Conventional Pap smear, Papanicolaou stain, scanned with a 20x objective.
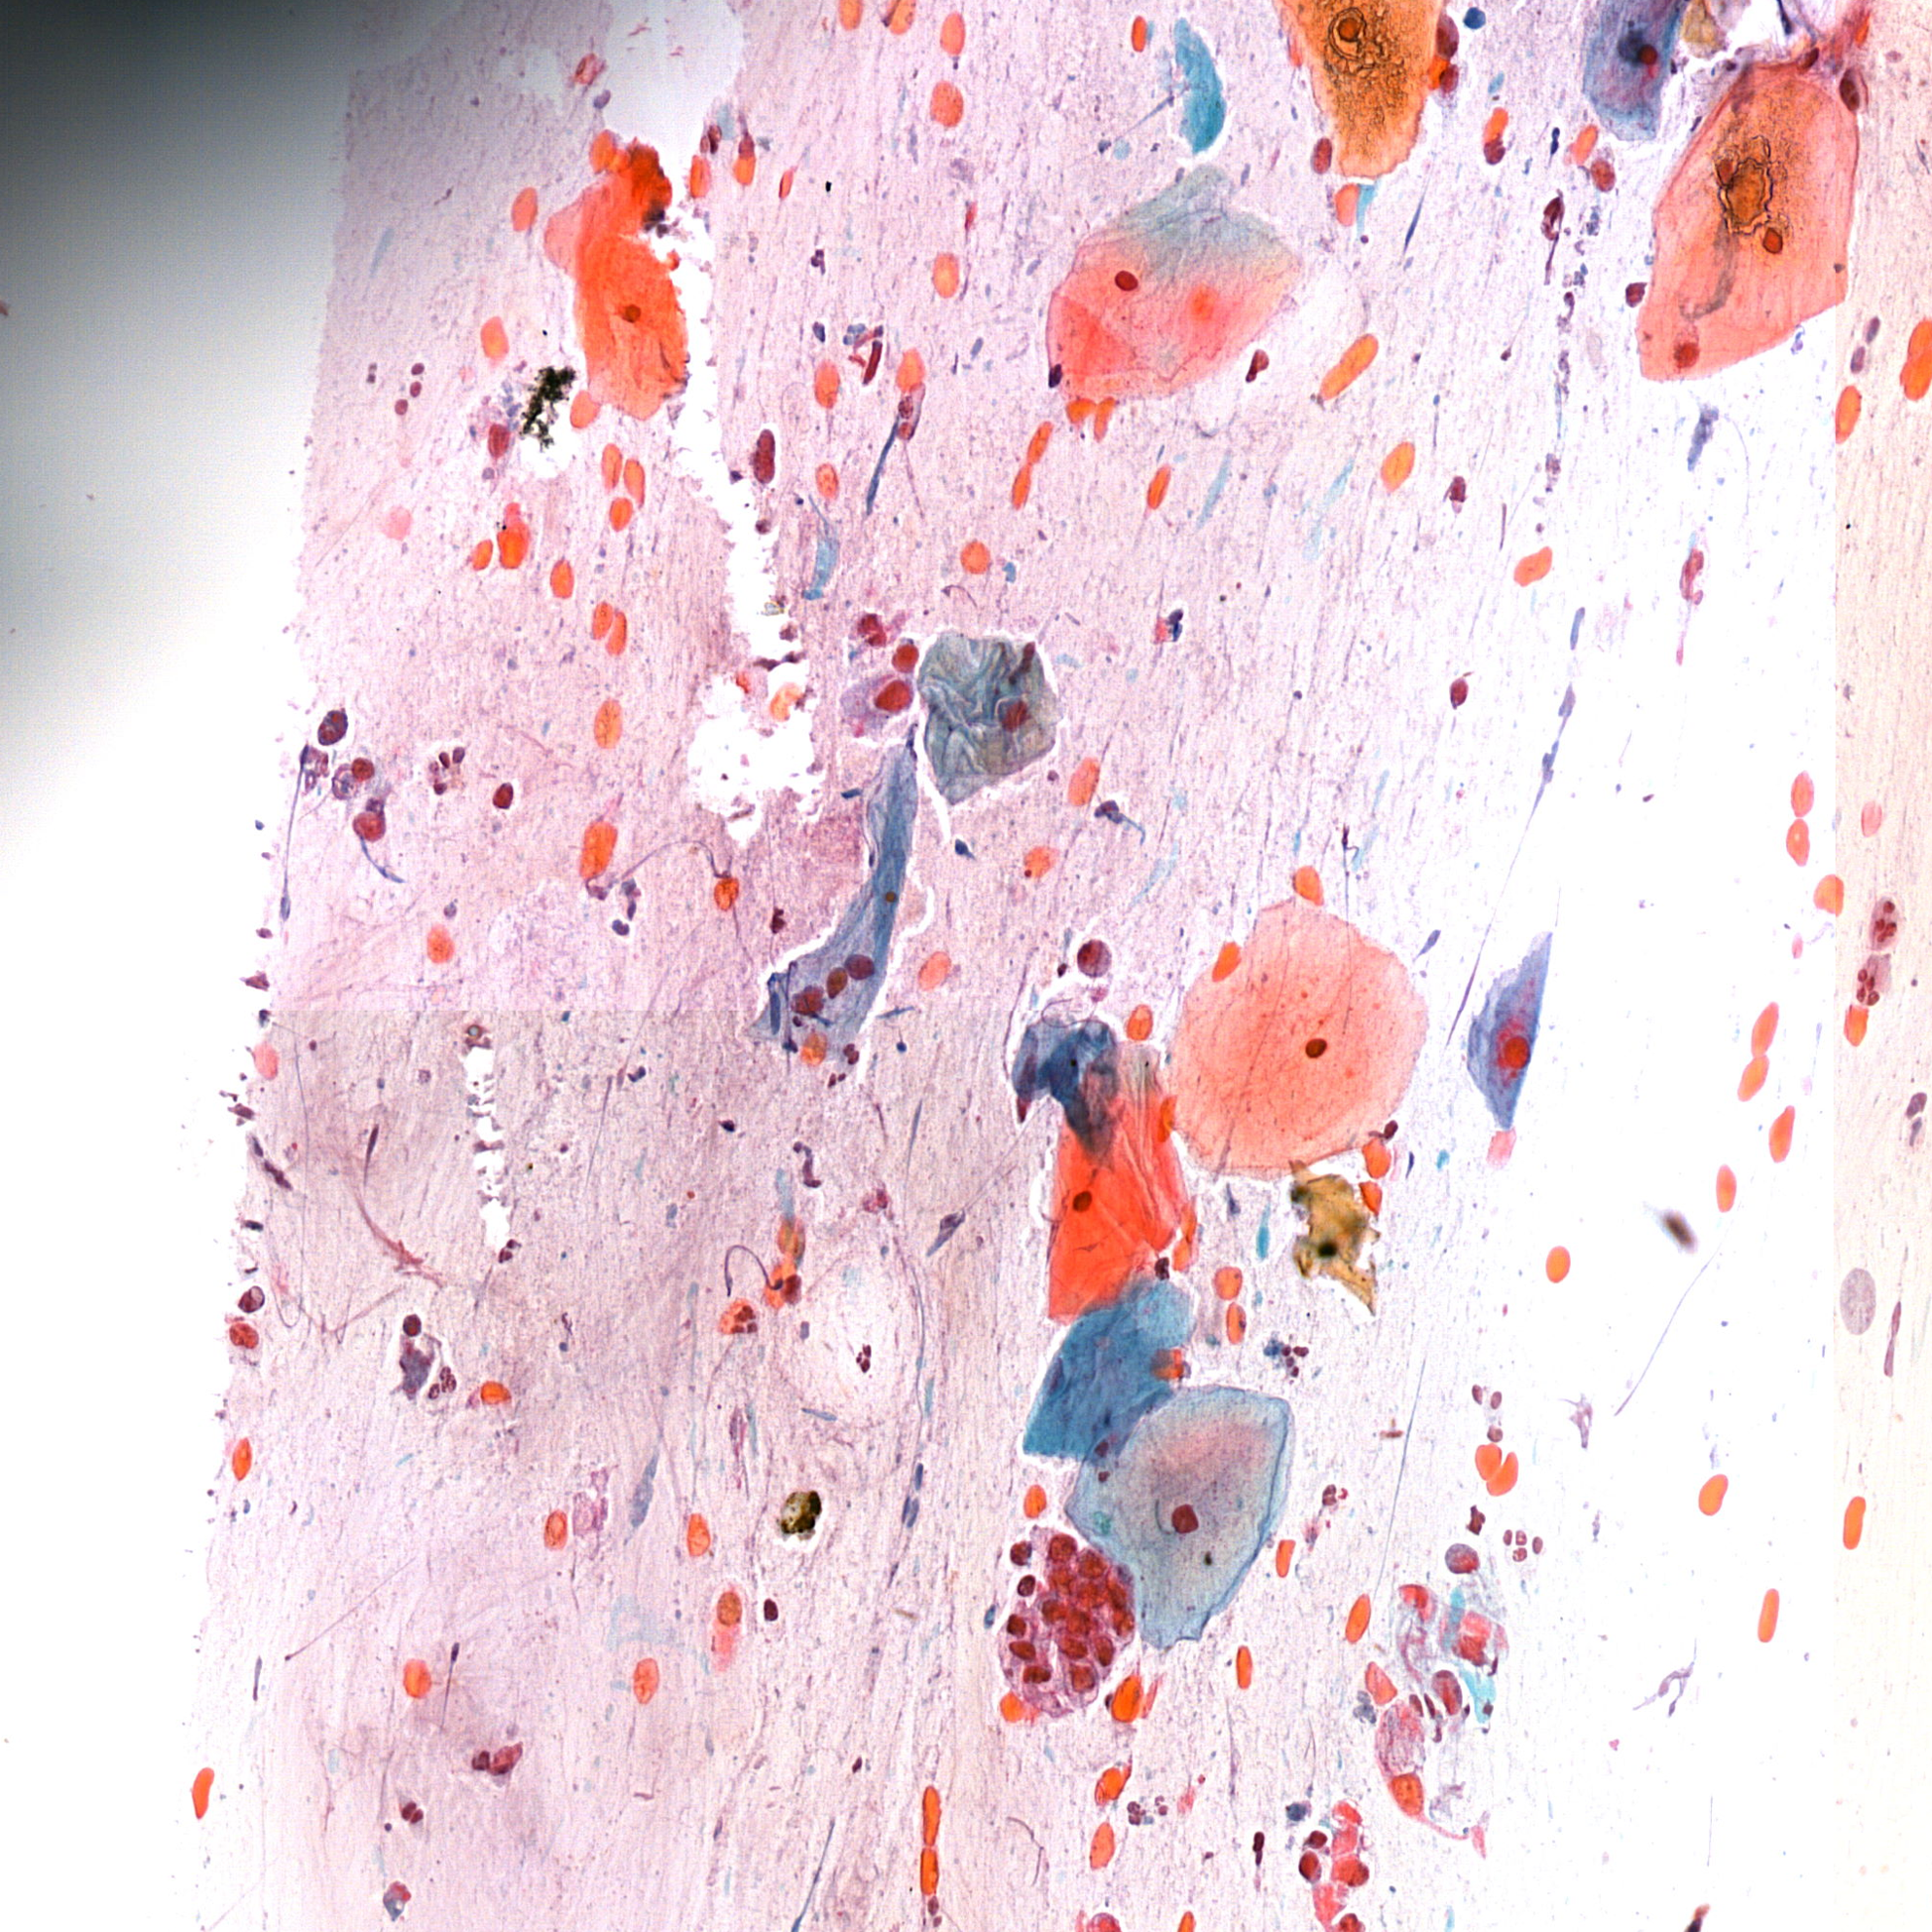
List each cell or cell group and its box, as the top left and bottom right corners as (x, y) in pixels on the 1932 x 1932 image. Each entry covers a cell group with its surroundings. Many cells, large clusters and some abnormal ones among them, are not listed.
Epithelial cell abnormality: (636, 733), (945, 1026)
Negative for intraepithelial lesion or malignancy (NILM): (1088, 805), (1518, 1240); (895, 1436), (1239, 1762)